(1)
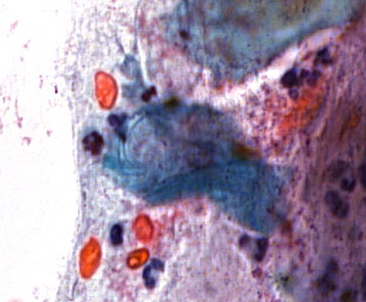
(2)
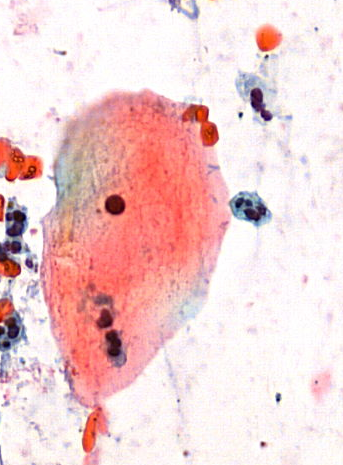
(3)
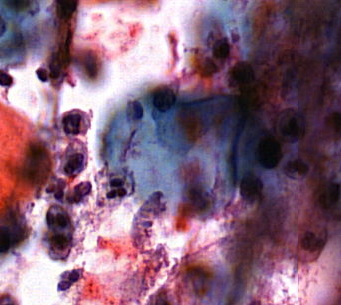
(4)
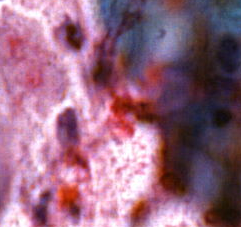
Conventional Pap smear, Papanicolaou stain, scanned with a 20x objective.
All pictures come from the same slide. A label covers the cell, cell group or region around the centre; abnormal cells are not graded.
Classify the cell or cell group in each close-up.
Image 1: not interpretable
Image 2: normal, NILM
Image 3: not interpretable
Image 4: not interpretable